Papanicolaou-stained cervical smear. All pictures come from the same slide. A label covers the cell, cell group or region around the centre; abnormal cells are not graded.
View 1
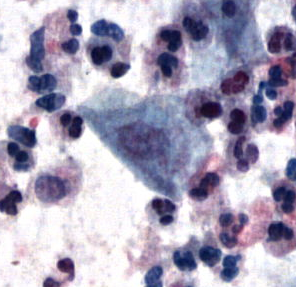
{"screening_result": "abnormal cells (epithelial cell abnormality)"}
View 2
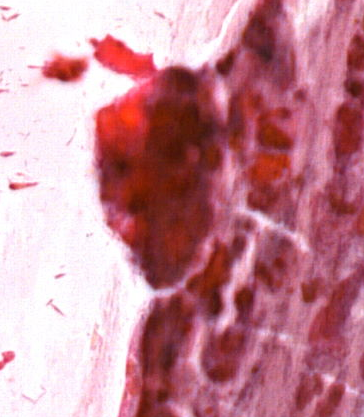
{"screening_result": "not interpretable"}
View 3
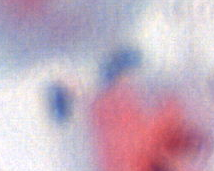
{"screening_result": "not interpretable"}
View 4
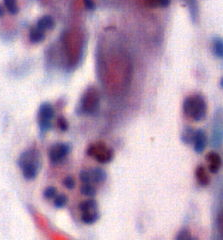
{"screening_result": "not interpretable"}